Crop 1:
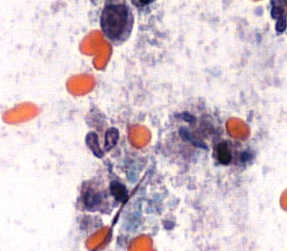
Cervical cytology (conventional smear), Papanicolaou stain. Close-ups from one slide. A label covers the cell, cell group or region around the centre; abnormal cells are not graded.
Unsuitable for assessment.
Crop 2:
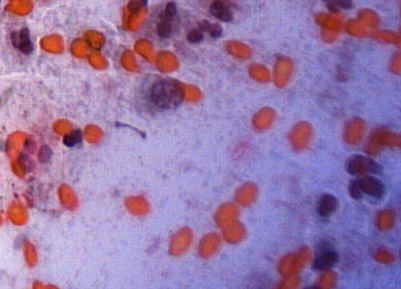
Classified as unsuitable for assessment.
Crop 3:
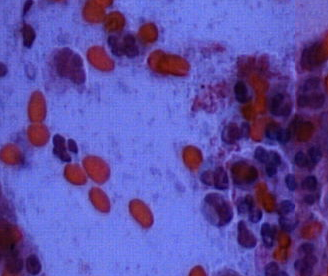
Unsuitable for assessment.
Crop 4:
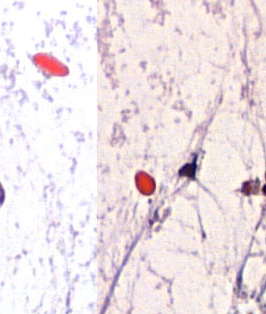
Interpretation: unsuitable for assessment.